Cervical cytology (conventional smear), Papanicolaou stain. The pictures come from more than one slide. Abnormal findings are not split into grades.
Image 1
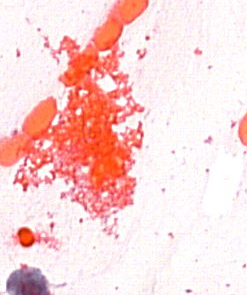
{"screening_result": "not interpretable"}
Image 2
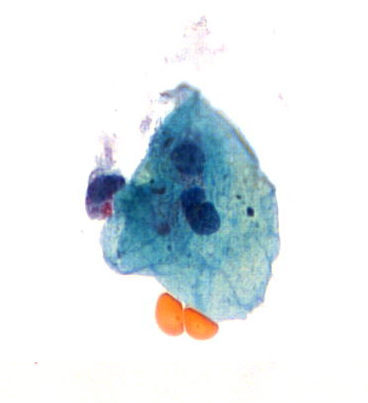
{"screening_result": "normal cells (NILM)"}
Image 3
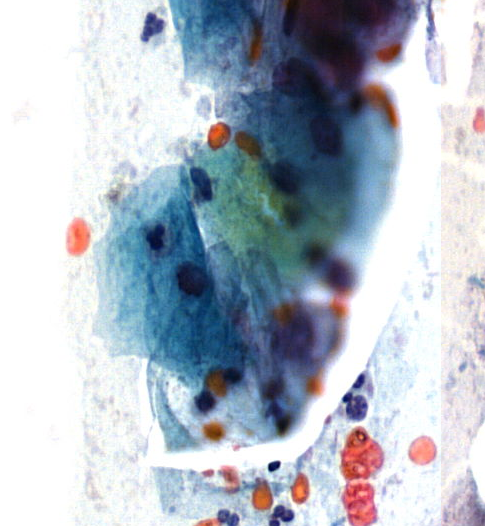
{"screening_result": "normal cells (NILM)"}
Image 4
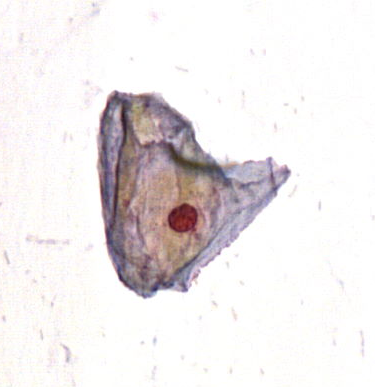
{"screening_result": "normal cells (NILM)"}
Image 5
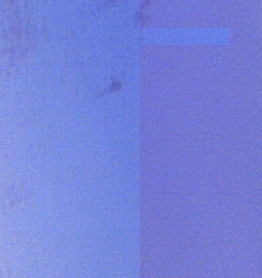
{"screening_result": "not interpretable"}